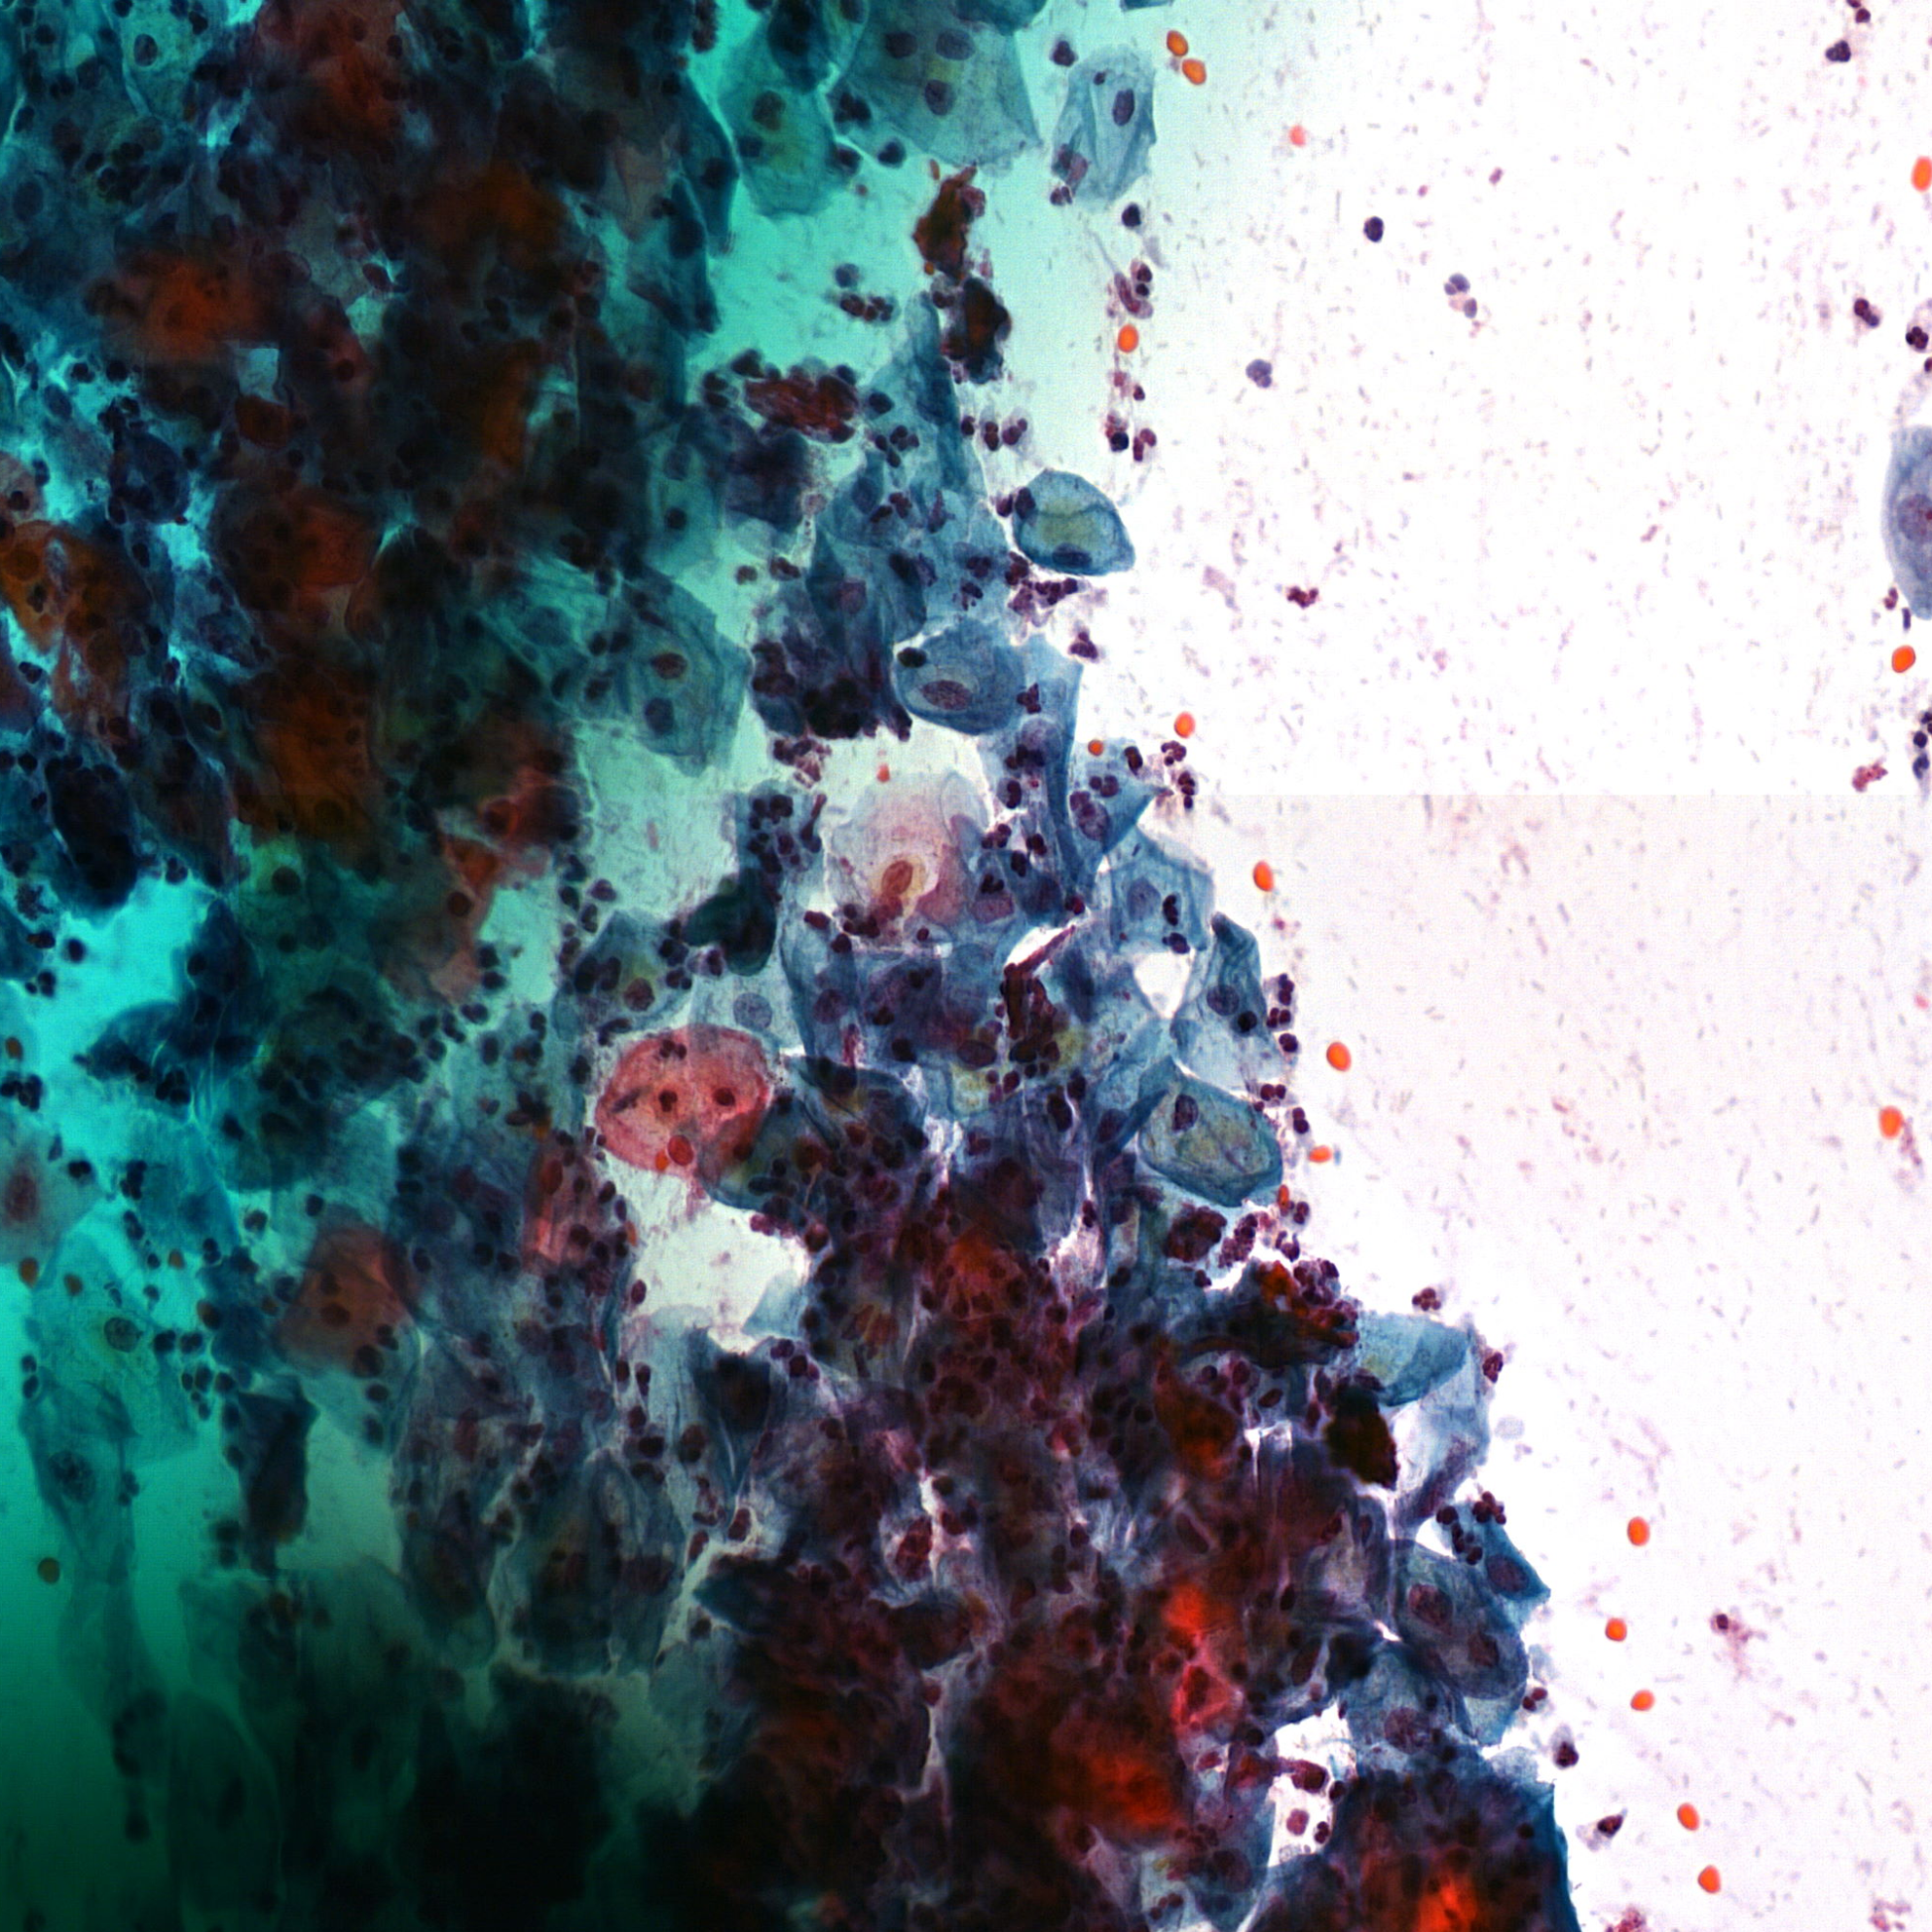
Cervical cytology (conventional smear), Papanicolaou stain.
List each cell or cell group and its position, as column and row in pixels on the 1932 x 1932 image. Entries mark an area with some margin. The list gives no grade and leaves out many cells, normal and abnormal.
Epithelial cell abnormality: column 1473, row 1623
No epithelial abnormality (NILM): column 1074, row 526; column 993, row 693; column 672, row 1090; column 1213, row 1138